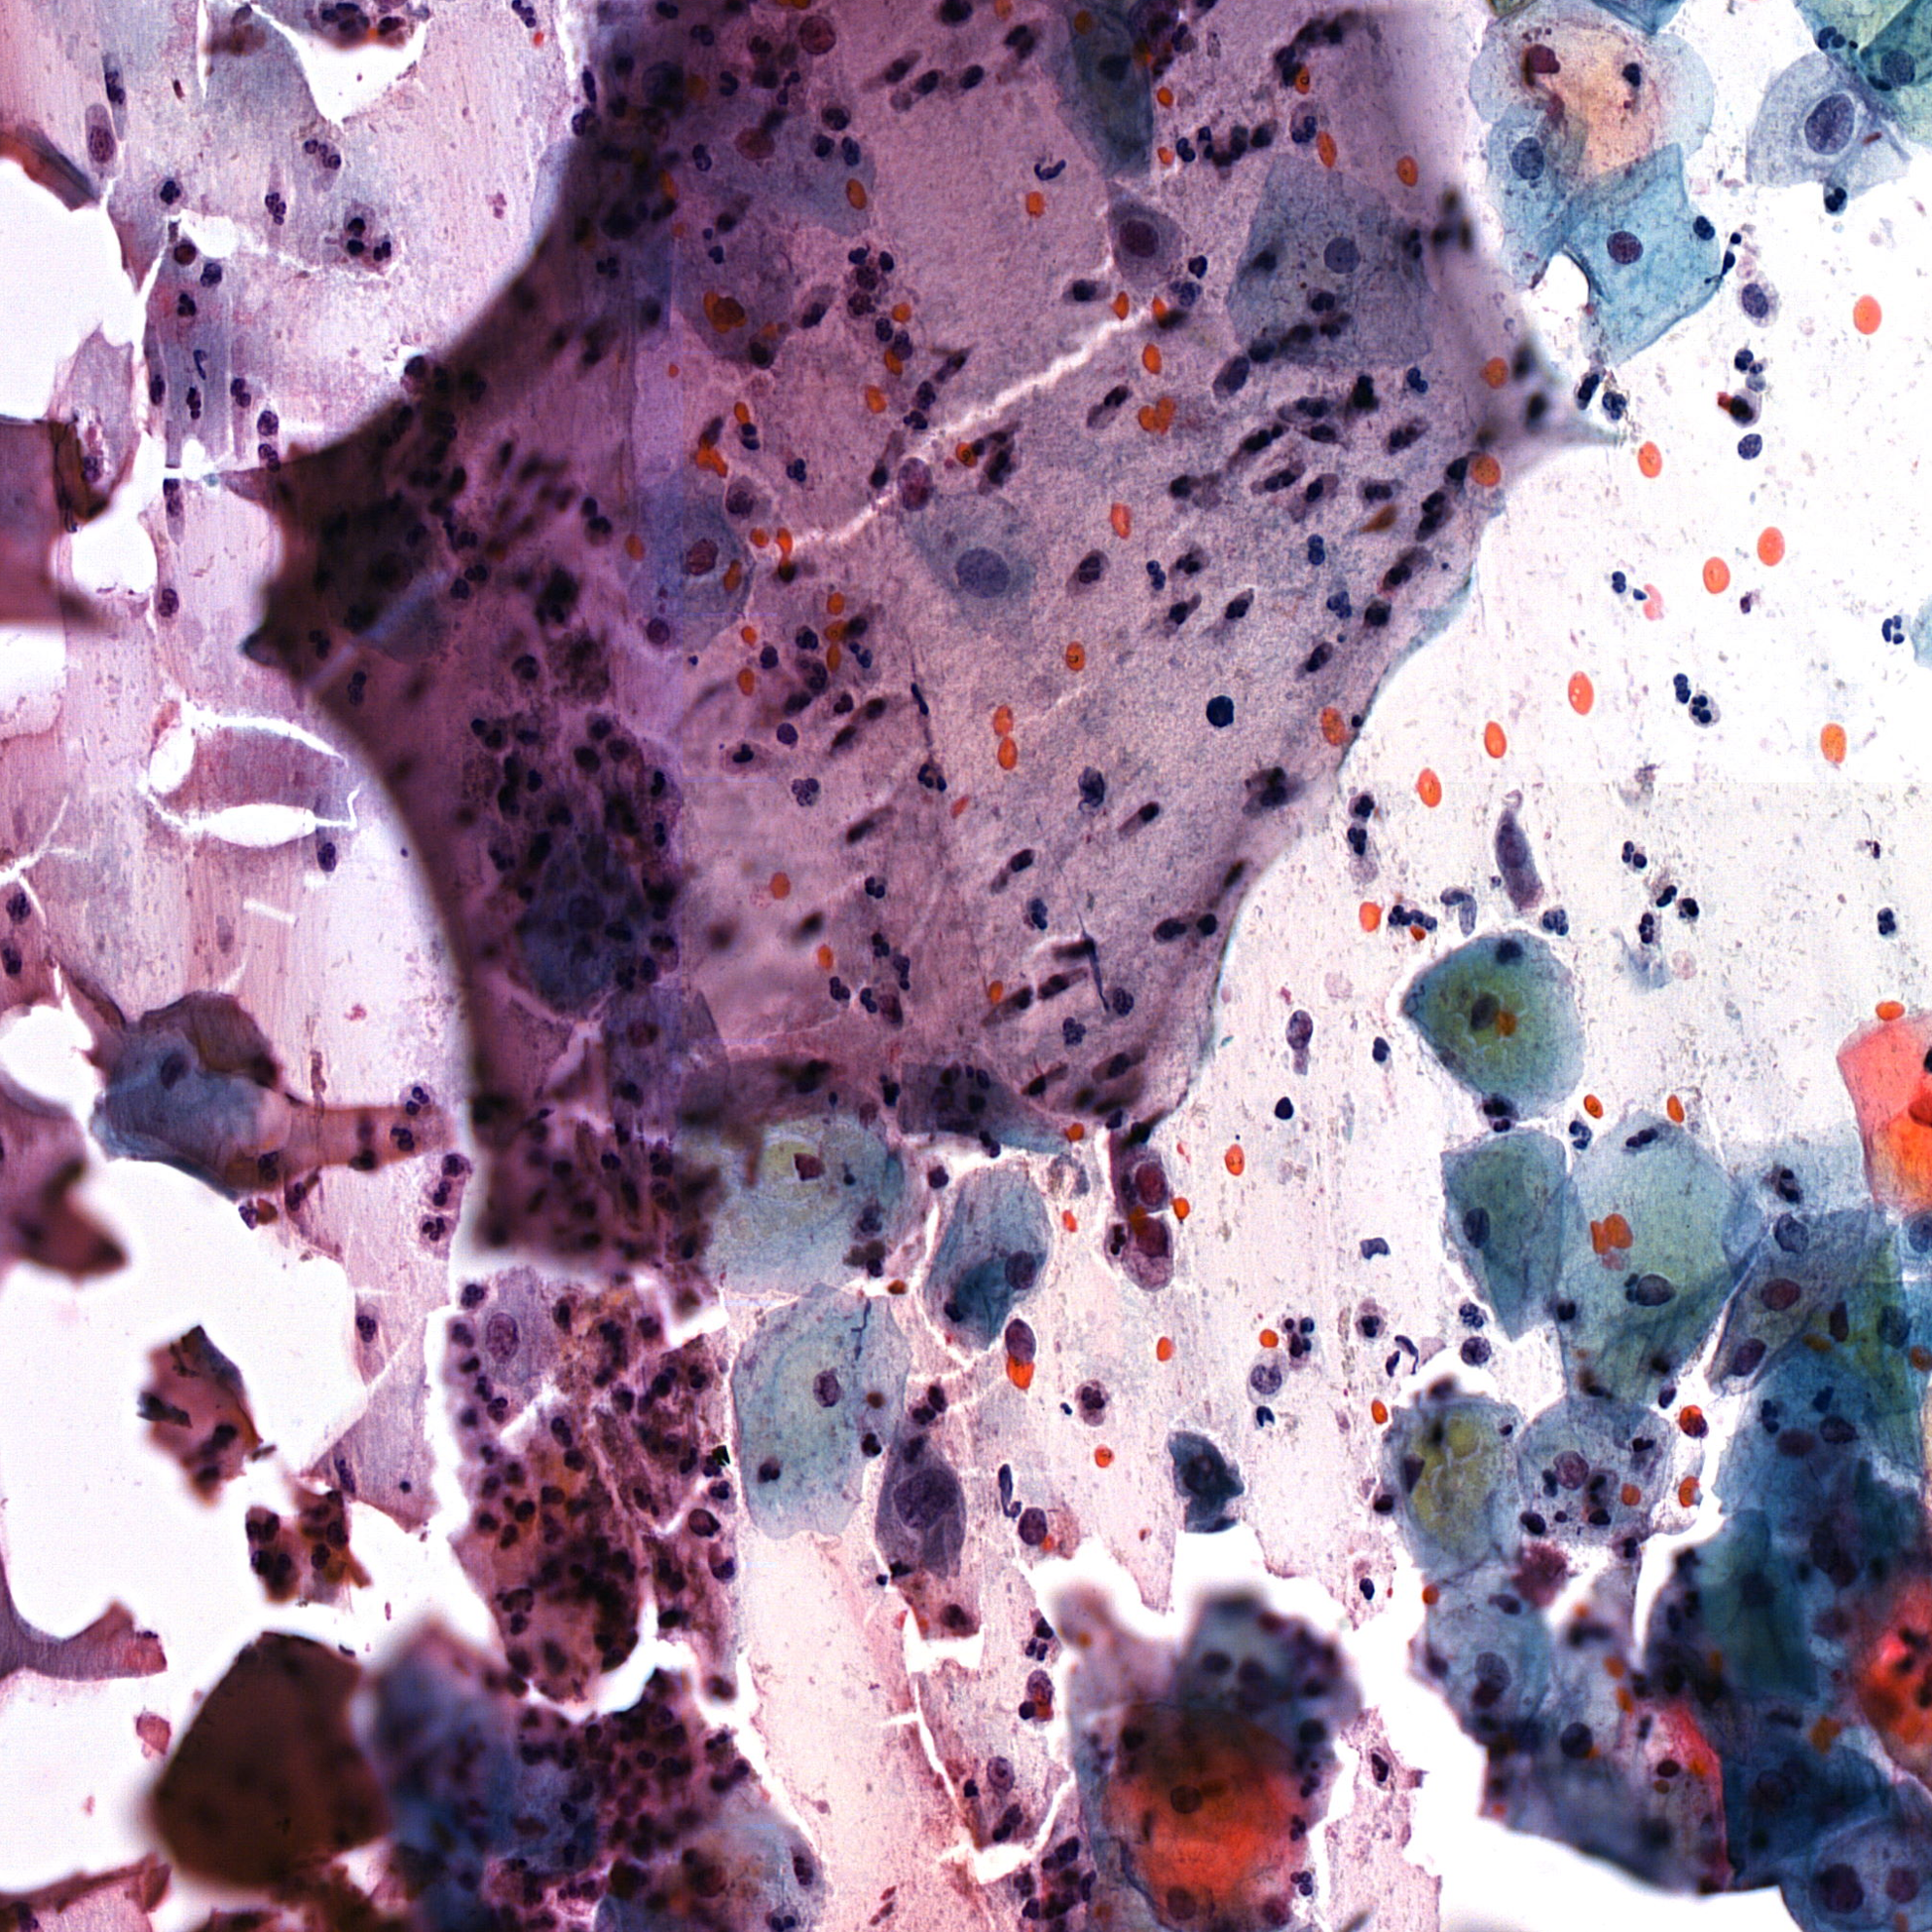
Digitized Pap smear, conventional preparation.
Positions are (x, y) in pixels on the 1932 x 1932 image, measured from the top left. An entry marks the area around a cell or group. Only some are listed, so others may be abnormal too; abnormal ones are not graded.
- (87, 89): normal cells (NILM)
- (1000, 585): normal cells (NILM)
- (1212, 1100): normal cells (NILM)
- (1887, 1119): normal cells (NILM)
- (705, 1121): normal cells (NILM)
- (66, 1209): normal cells (NILM)
- (328, 1243): normal cells (NILM)
- (985, 1258): normal cells (NILM)
- (1768, 1337): abnormal epithelial cells
- (1235, 1820): normal cells (NILM)
- (1778, 1877): abnormal epithelial cells